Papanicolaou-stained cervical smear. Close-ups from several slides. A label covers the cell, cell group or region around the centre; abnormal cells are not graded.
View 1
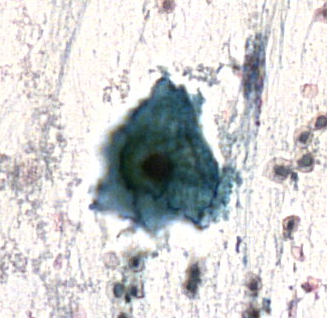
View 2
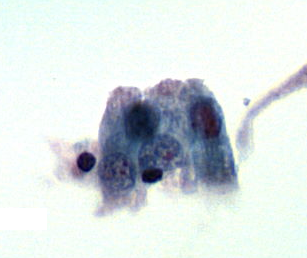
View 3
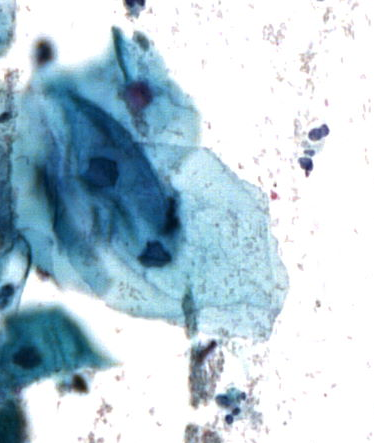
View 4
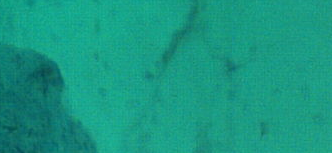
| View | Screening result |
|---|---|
| 1 | unsuitable for assessment |
| 2 | no epithelial abnormality (NILM) |
| 3 | no epithelial abnormality (NILM) |
| 4 | unsuitable for assessment |